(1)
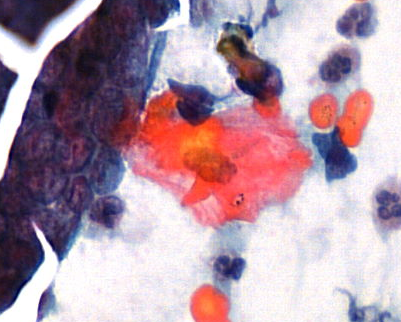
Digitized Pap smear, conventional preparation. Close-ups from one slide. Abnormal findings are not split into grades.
Interpretation: abnormal epithelial cells.
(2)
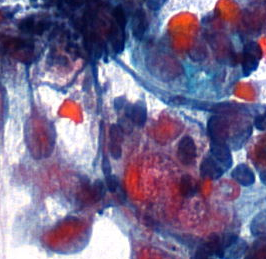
Classified as abnormal epithelial cells.
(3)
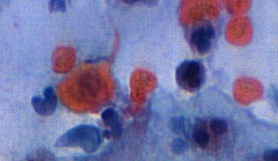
Interpretation: abnormal epithelial cells.
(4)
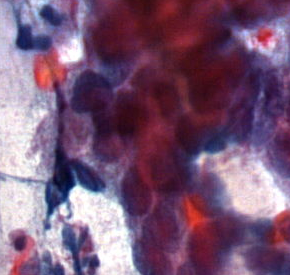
Read as abnormal epithelial cells.
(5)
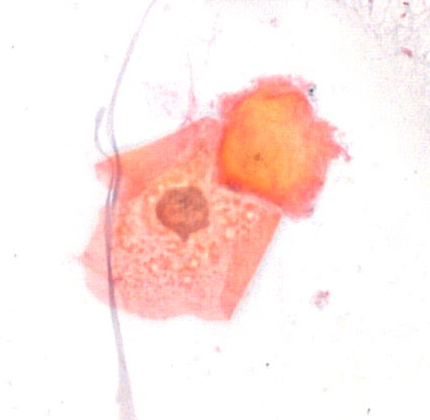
Seen here: abnormal epithelial cells.
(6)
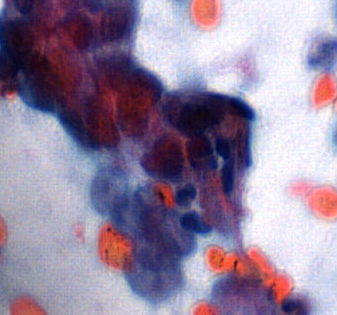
Interpretation: abnormal epithelial cells.
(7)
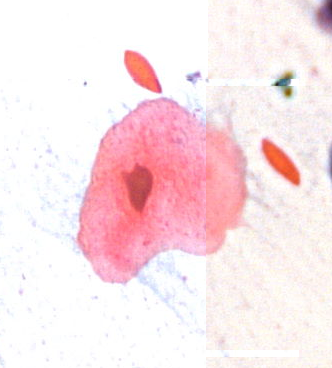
Abnormal epithelial cells.
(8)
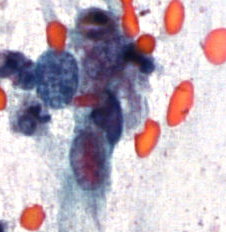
Interpretation: abnormal epithelial cells.